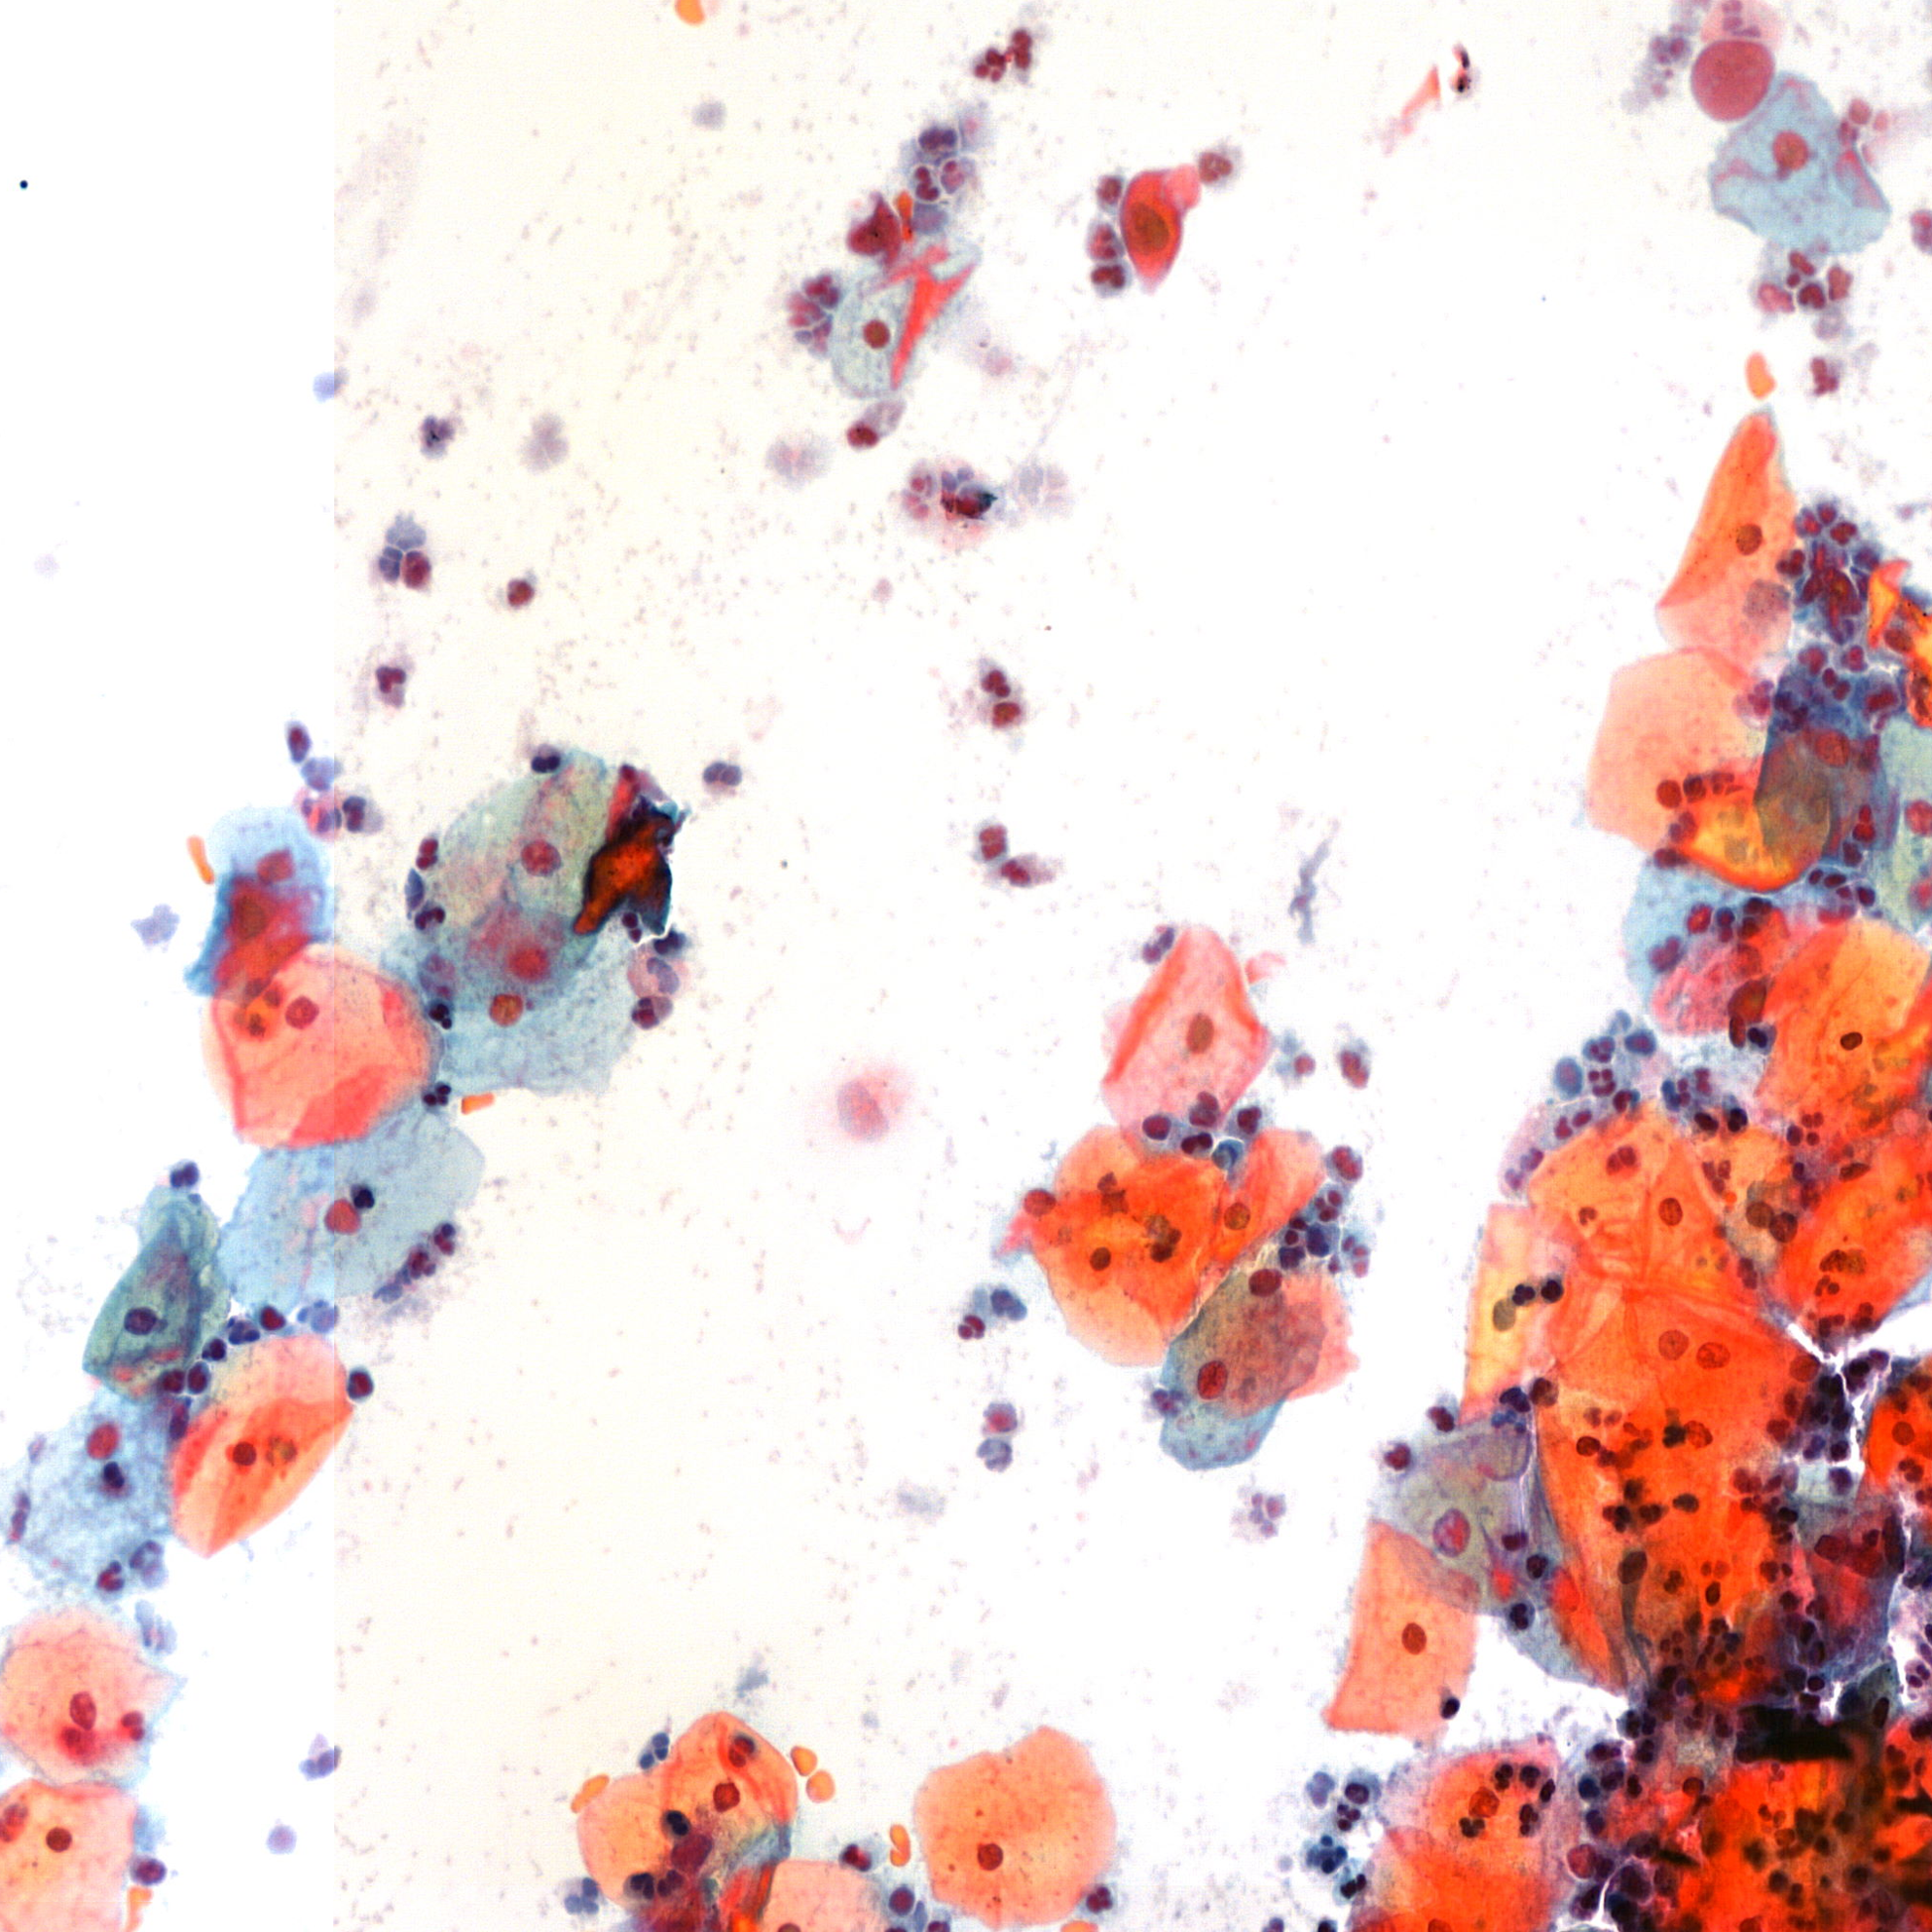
Digitized Pap smear, conventional preparation.
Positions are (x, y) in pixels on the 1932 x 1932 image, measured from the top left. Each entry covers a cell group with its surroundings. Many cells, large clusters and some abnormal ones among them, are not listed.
1. Negative for intraepithelial lesion or malignancy (NILM): (271, 902)
2. Negative for intraepithelial lesion or malignancy (NILM): (531, 925)
3. Negative for intraepithelial lesion or malignancy (NILM): (1252, 1361)
4. Negative for intraepithelial lesion or malignancy (NILM): (1474, 1505)